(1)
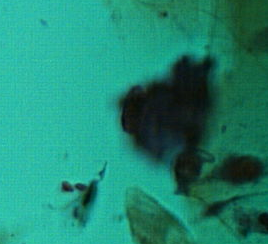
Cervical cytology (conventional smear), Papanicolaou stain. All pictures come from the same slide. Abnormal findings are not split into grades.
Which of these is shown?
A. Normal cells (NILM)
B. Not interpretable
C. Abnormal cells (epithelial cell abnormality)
B. Not interpretable
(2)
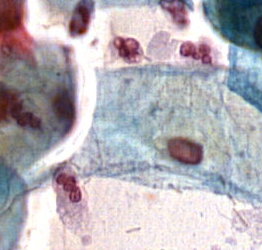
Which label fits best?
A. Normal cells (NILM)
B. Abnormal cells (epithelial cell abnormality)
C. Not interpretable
A. Normal cells (NILM)
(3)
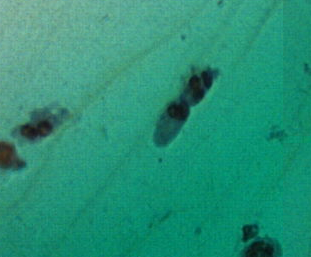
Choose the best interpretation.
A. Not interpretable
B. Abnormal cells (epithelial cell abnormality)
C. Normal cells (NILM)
A. Not interpretable